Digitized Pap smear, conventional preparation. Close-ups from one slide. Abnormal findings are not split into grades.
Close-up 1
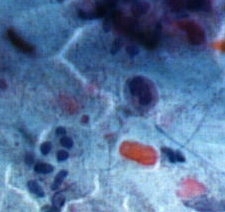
Screening result: unsuitable for assessment
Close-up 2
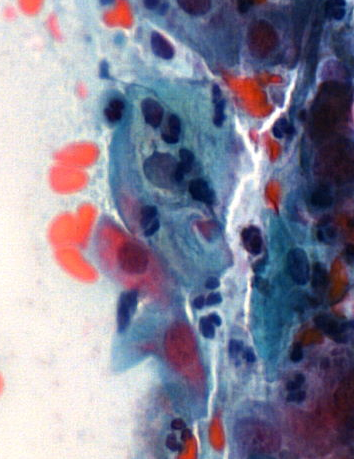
Screening result: normal cells (NILM)